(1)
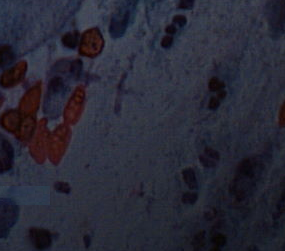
Cervical cytology (conventional smear), Papanicolaou stain.
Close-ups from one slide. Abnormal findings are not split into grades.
Screening result: not suitable for evaluation
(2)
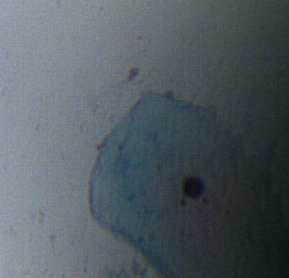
Screening result: not suitable for evaluation
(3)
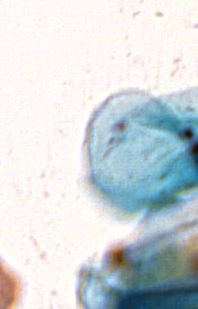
Screening result: not suitable for evaluation
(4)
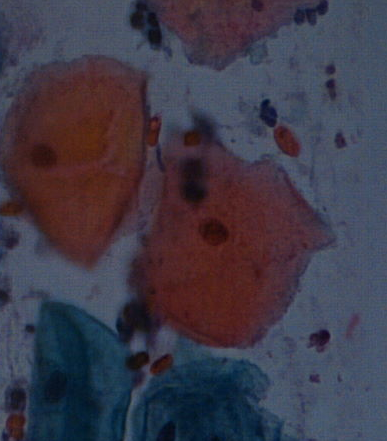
Screening result: not suitable for evaluation
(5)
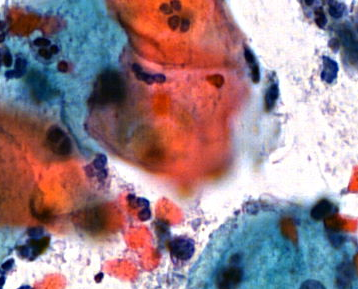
Screening result: not suitable for evaluation